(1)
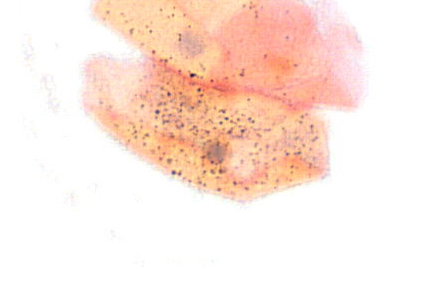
Digitized Pap smear, conventional preparation.
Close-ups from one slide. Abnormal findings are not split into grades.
Not suitable for evaluation.
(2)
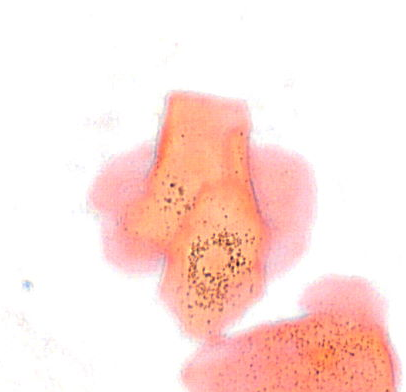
Seen here: not suitable for evaluation.
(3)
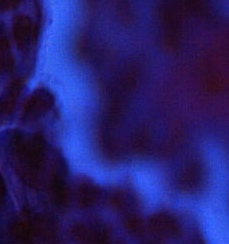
Interpretation: not suitable for evaluation.
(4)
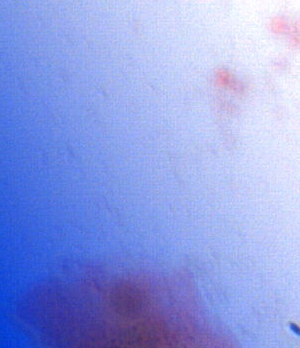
Classified as not suitable for evaluation.
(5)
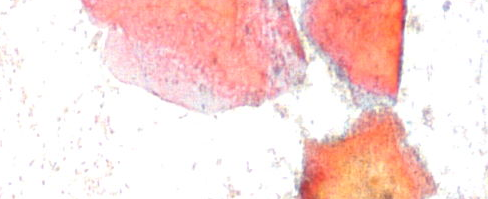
Seen here: not suitable for evaluation.
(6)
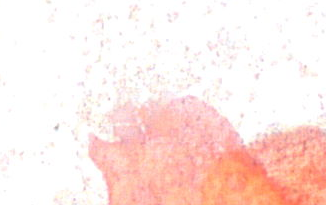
Interpretation: not suitable for evaluation.